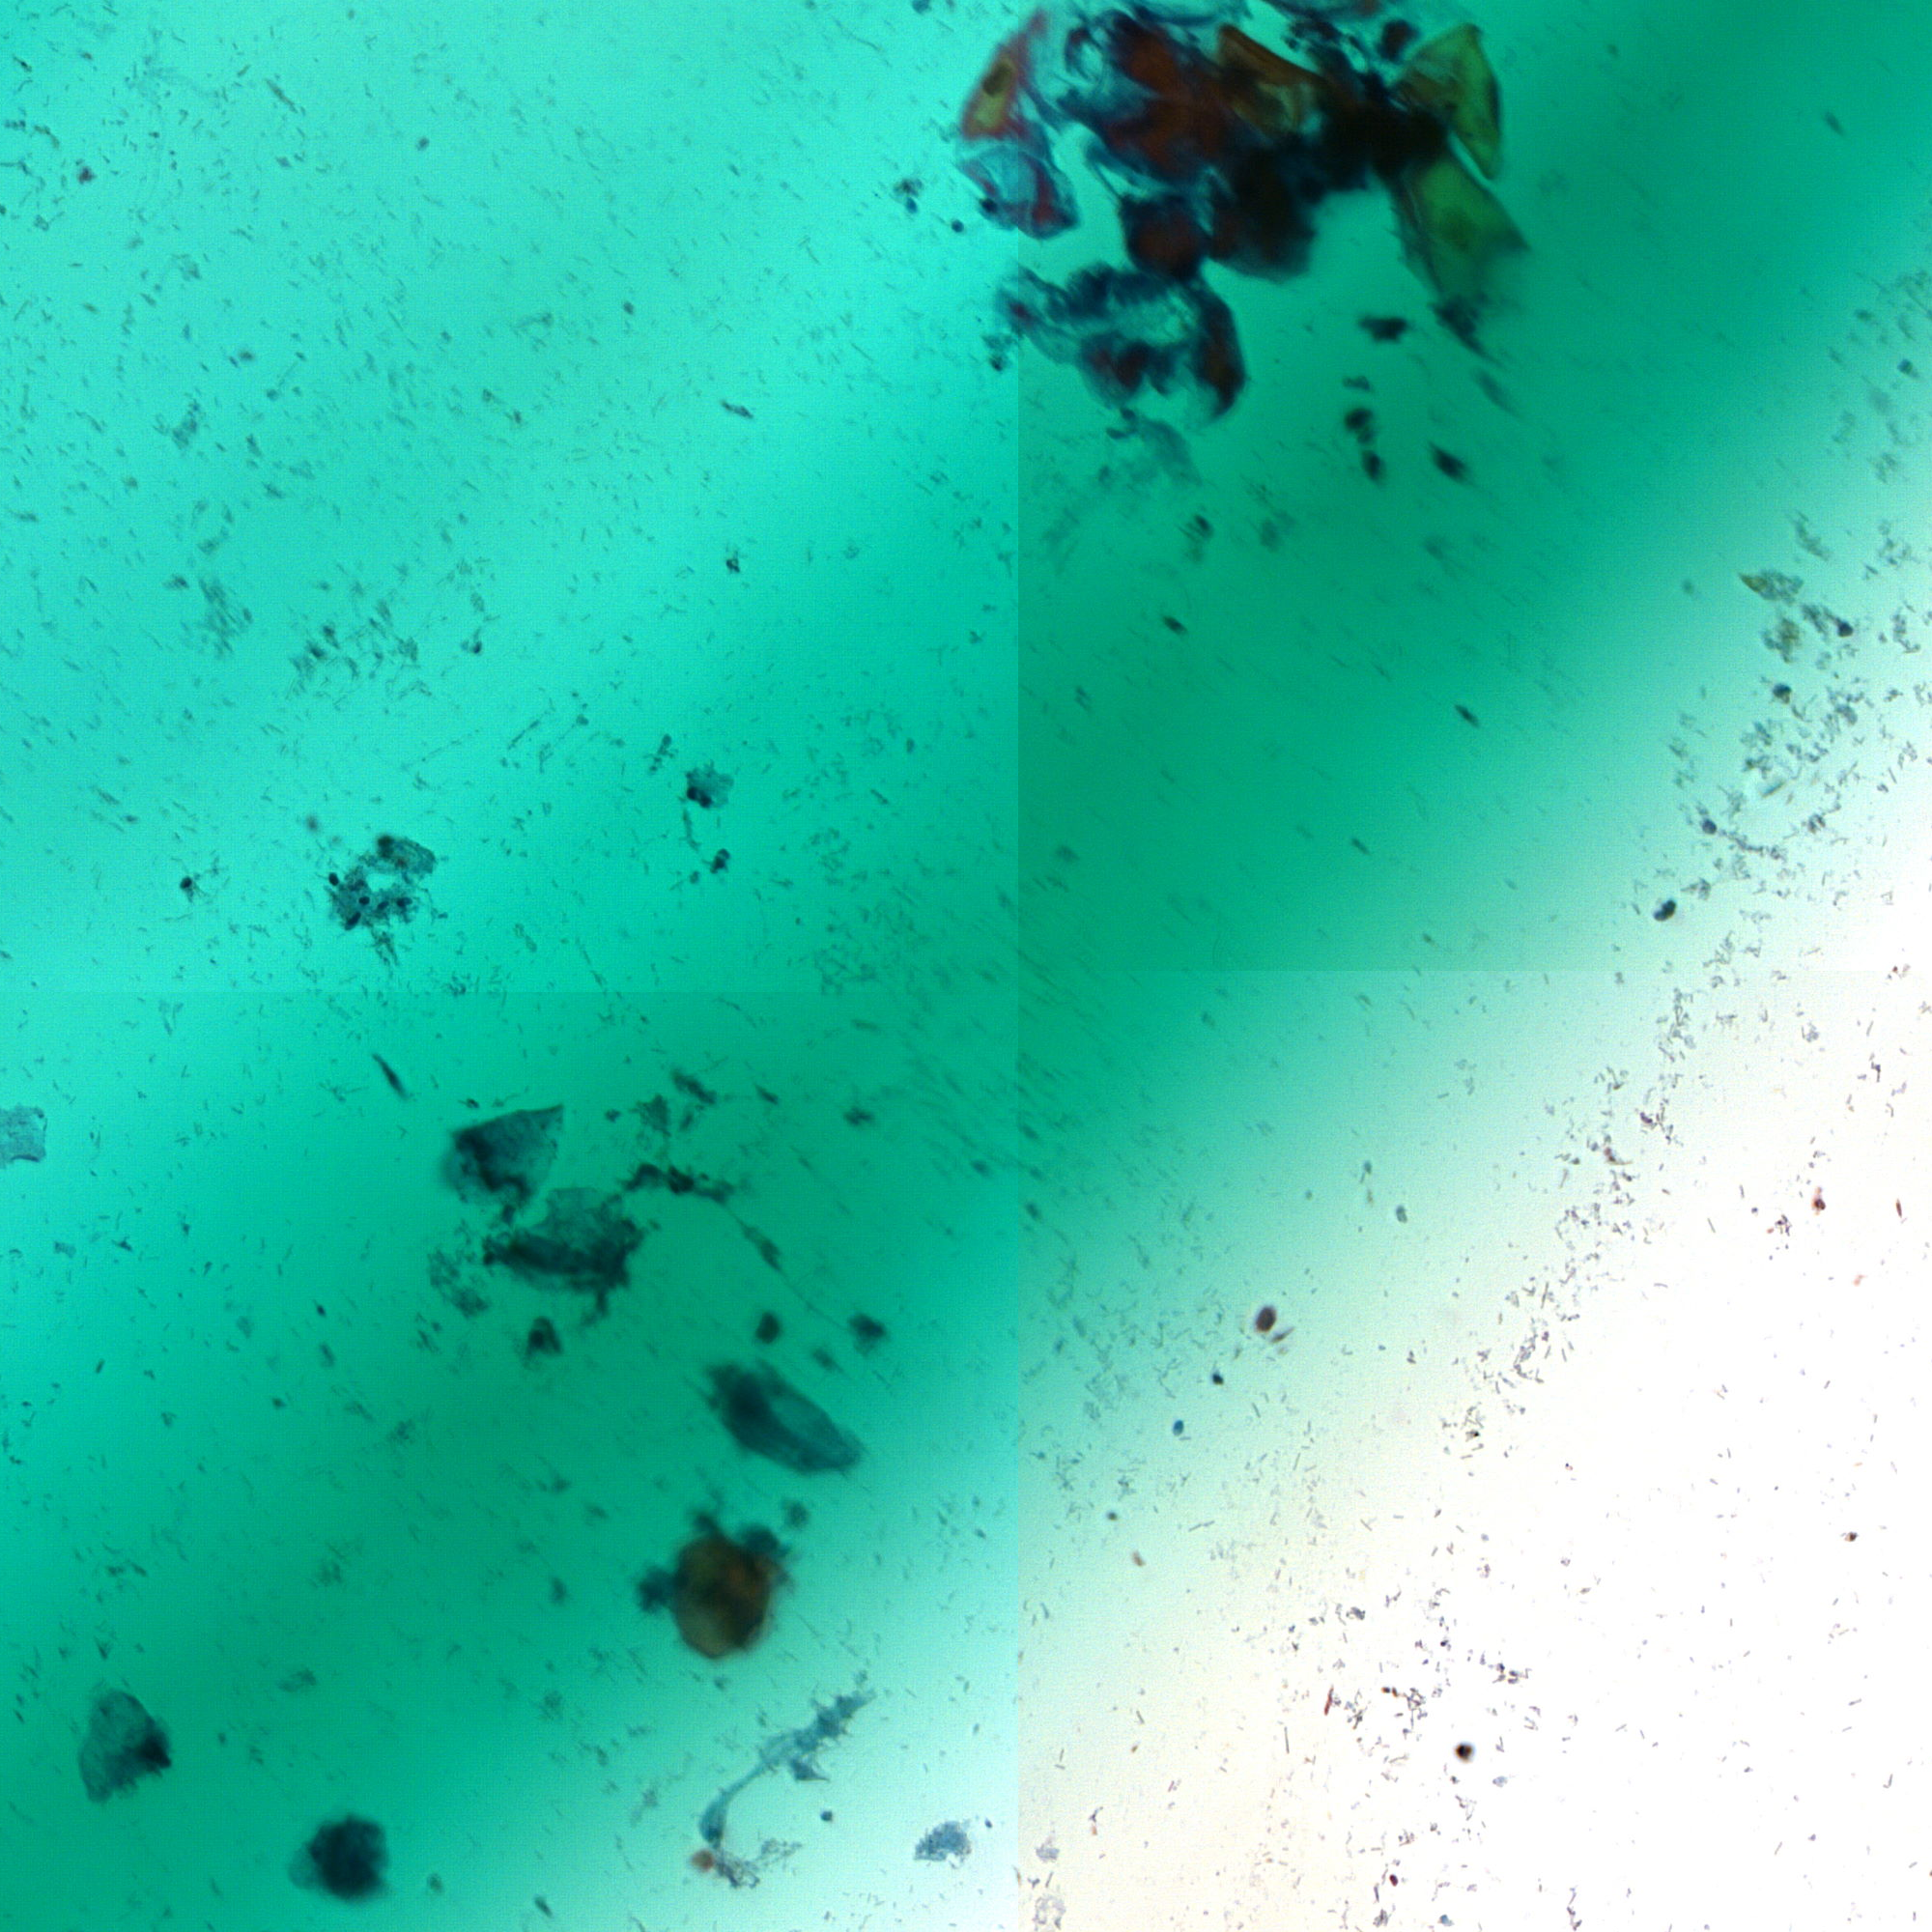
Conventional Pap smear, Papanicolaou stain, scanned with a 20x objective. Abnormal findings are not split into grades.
Unsuitable for assessment.